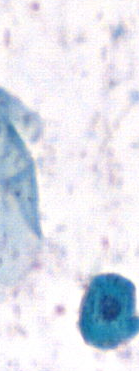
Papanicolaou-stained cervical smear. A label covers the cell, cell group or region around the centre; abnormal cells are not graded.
Seen here: normal cells (NILM).